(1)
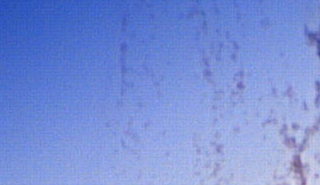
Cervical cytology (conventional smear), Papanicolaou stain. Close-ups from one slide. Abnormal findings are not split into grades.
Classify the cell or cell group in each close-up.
Classified as not interpretable.
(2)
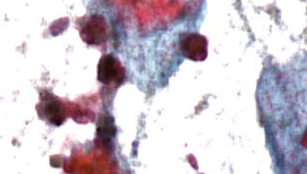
Not interpretable.
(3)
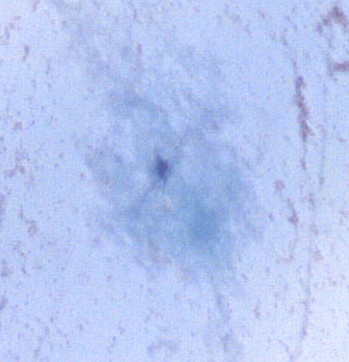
Seen here: not interpretable.
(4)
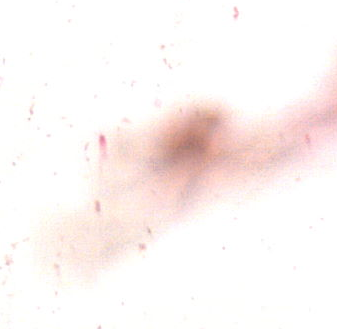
Classified as not interpretable.
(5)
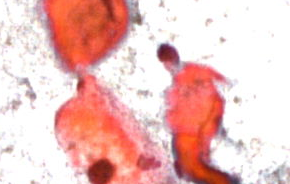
Not interpretable.
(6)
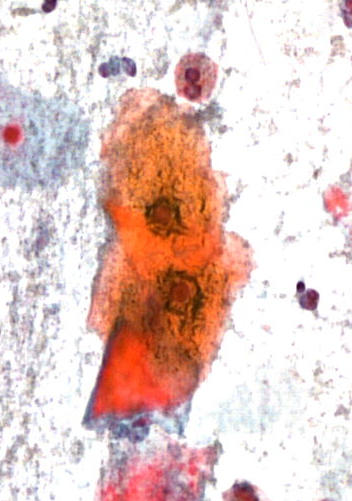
Interpretation: not interpretable.
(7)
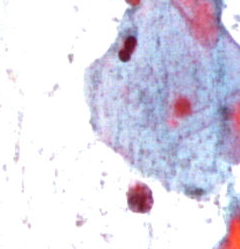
Seen here: not interpretable.
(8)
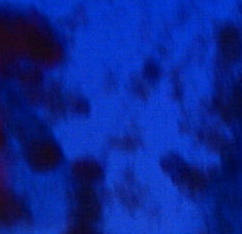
Seen here: not interpretable.